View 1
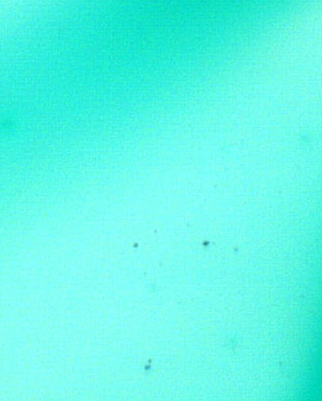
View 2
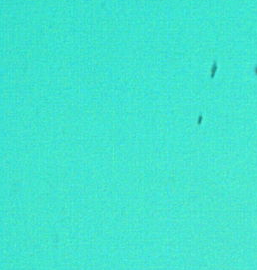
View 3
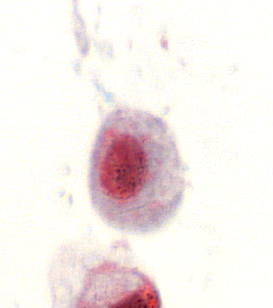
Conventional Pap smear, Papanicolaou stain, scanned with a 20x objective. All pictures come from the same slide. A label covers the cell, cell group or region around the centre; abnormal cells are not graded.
View 1: not suitable for evaluation
View 2: not suitable for evaluation
View 3: not suitable for evaluation